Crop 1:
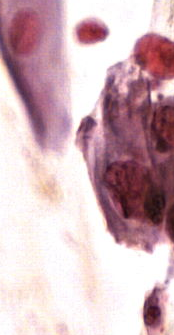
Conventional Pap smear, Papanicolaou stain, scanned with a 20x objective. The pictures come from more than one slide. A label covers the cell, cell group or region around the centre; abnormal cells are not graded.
Screening result: abnormal epithelial cells
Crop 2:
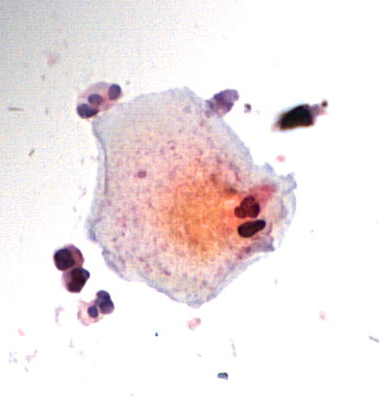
Screening result: normal, NILM